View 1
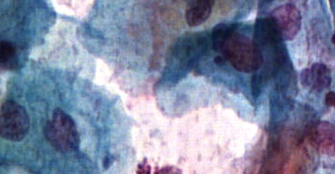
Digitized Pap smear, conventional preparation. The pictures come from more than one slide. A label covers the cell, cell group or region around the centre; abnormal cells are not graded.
Classified as abnormal epithelial cells.
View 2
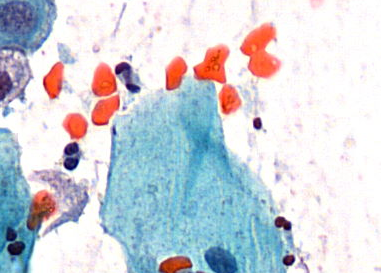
Interpretation: unsuitable for assessment.
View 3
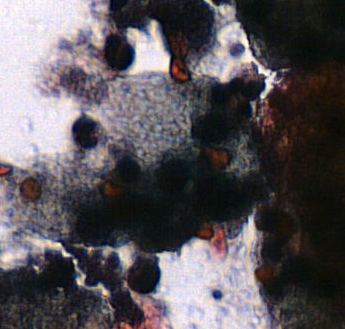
Seen here: unsuitable for assessment.
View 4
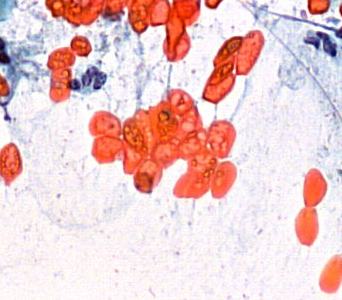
Classified as unsuitable for assessment.
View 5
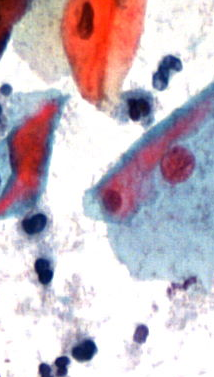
Classified as normal cells (NILM).